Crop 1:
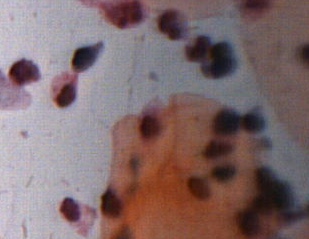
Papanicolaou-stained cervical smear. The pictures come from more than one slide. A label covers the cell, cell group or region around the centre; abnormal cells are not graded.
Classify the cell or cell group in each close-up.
Seen here: normal cells (NILM).
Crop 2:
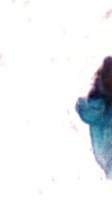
Interpretation: not suitable for evaluation.
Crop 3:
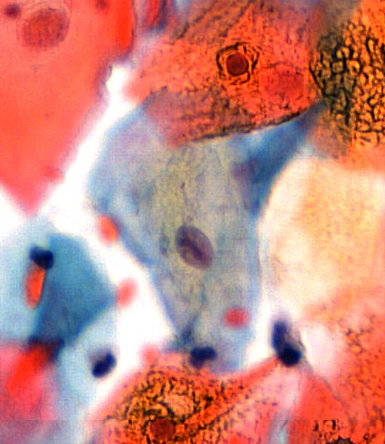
Read as normal cells (NILM).
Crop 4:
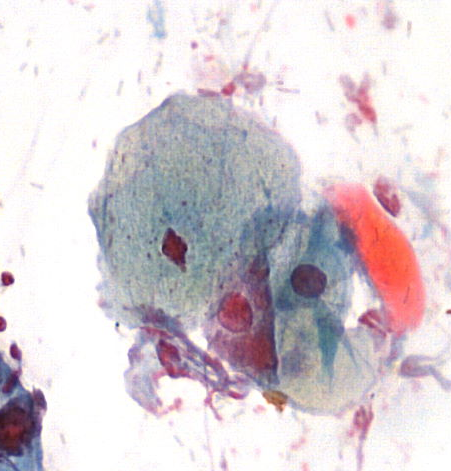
Normal cells (NILM).
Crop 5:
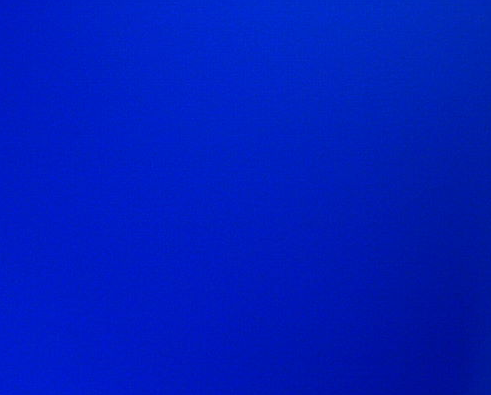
Not suitable for evaluation.